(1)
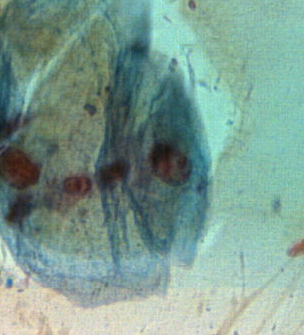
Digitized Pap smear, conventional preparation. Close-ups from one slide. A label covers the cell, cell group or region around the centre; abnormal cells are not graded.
Screening result: normal, NILM
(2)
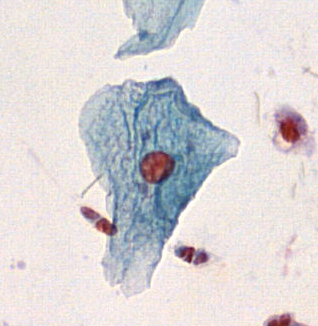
Screening result: normal, NILM
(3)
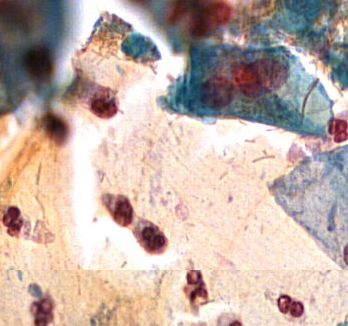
Screening result: abnormal cells (epithelial cell abnormality)
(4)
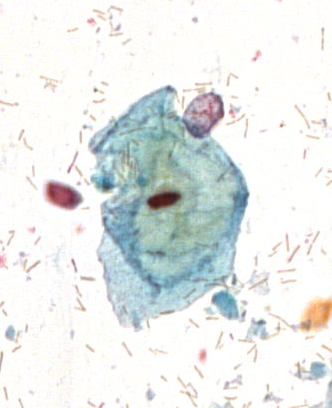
Screening result: normal, NILM
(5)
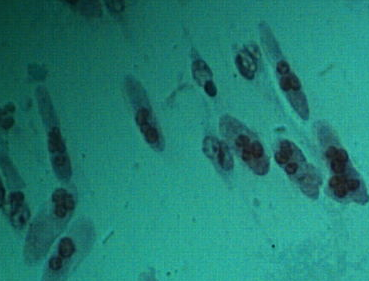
Screening result: normal, NILM
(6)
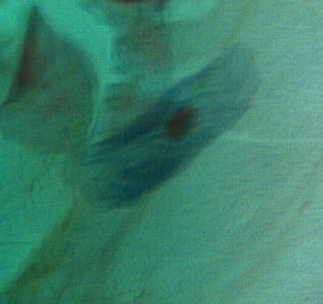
Screening result: unsuitable for assessment